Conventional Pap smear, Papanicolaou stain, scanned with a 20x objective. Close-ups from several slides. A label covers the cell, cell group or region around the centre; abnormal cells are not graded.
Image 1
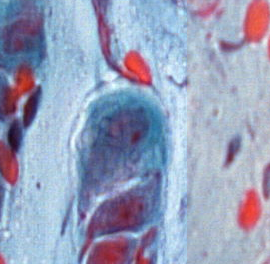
Classified as normal, NILM.
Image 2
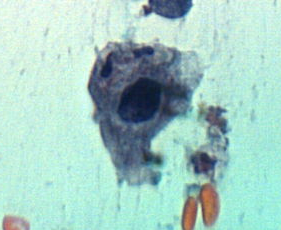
Seen here: abnormal epithelial cells.
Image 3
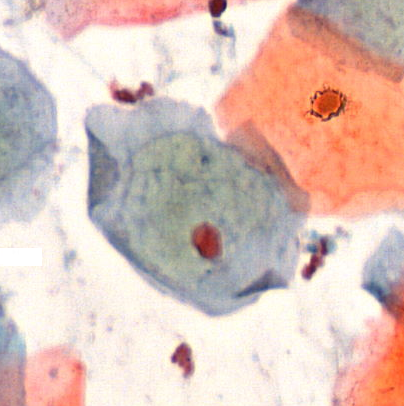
Normal, NILM.
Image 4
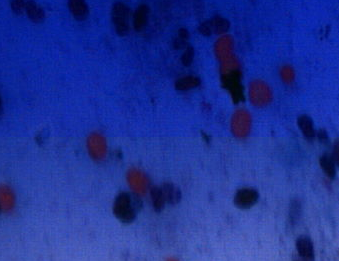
Read as unsuitable for assessment.
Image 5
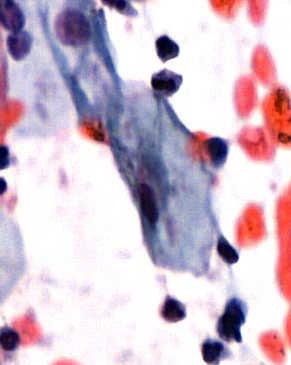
Interpretation: normal, NILM.
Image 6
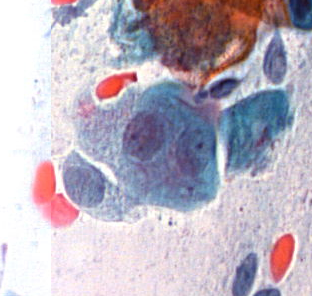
Normal, NILM.
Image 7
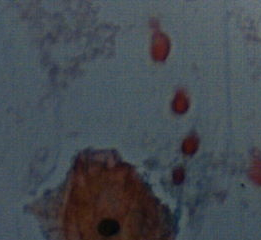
Unsuitable for assessment.
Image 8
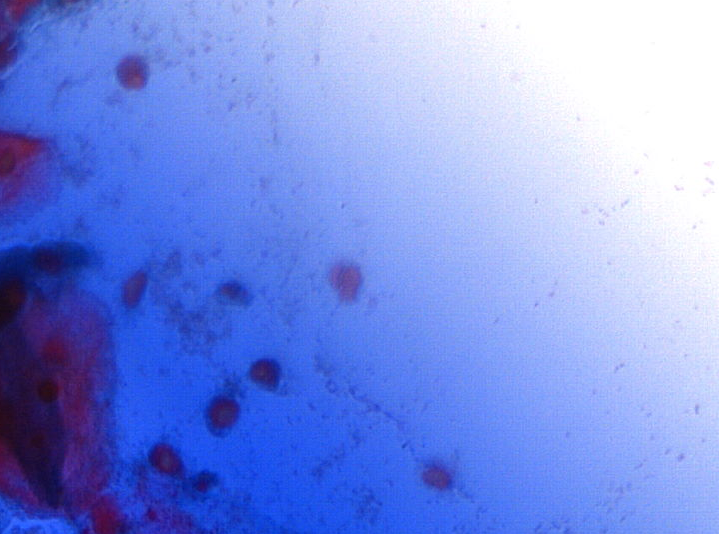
Classified as unsuitable for assessment.